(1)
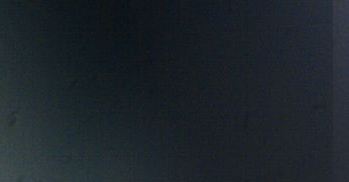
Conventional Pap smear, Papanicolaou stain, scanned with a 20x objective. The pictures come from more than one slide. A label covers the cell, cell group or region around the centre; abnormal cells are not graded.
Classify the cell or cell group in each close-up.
Not suitable for evaluation.
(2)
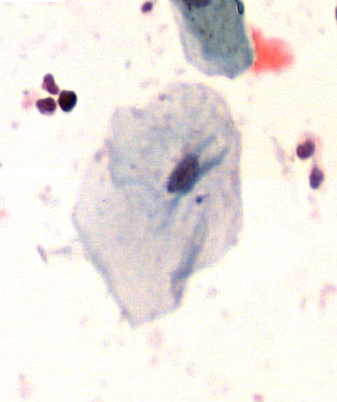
Classified as normal cells (NILM).
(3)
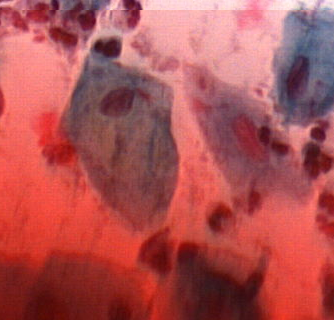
Normal cells (NILM).
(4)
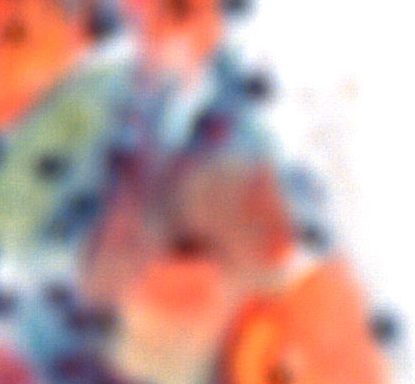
Seen here: not suitable for evaluation.
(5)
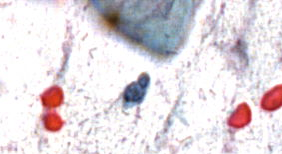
Classified as not suitable for evaluation.
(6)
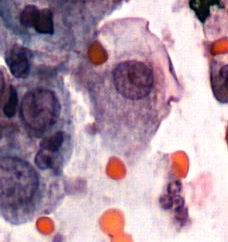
Read as abnormal epithelial cells.